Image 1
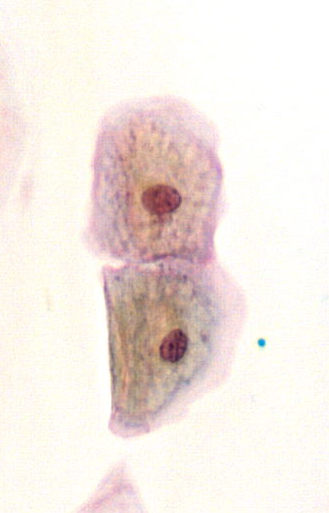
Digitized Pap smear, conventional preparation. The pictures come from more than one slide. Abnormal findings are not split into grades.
Screening result: no epithelial abnormality (NILM)
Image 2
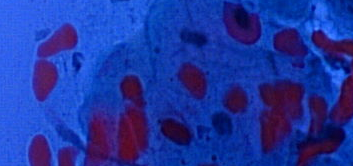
Screening result: unsuitable for assessment